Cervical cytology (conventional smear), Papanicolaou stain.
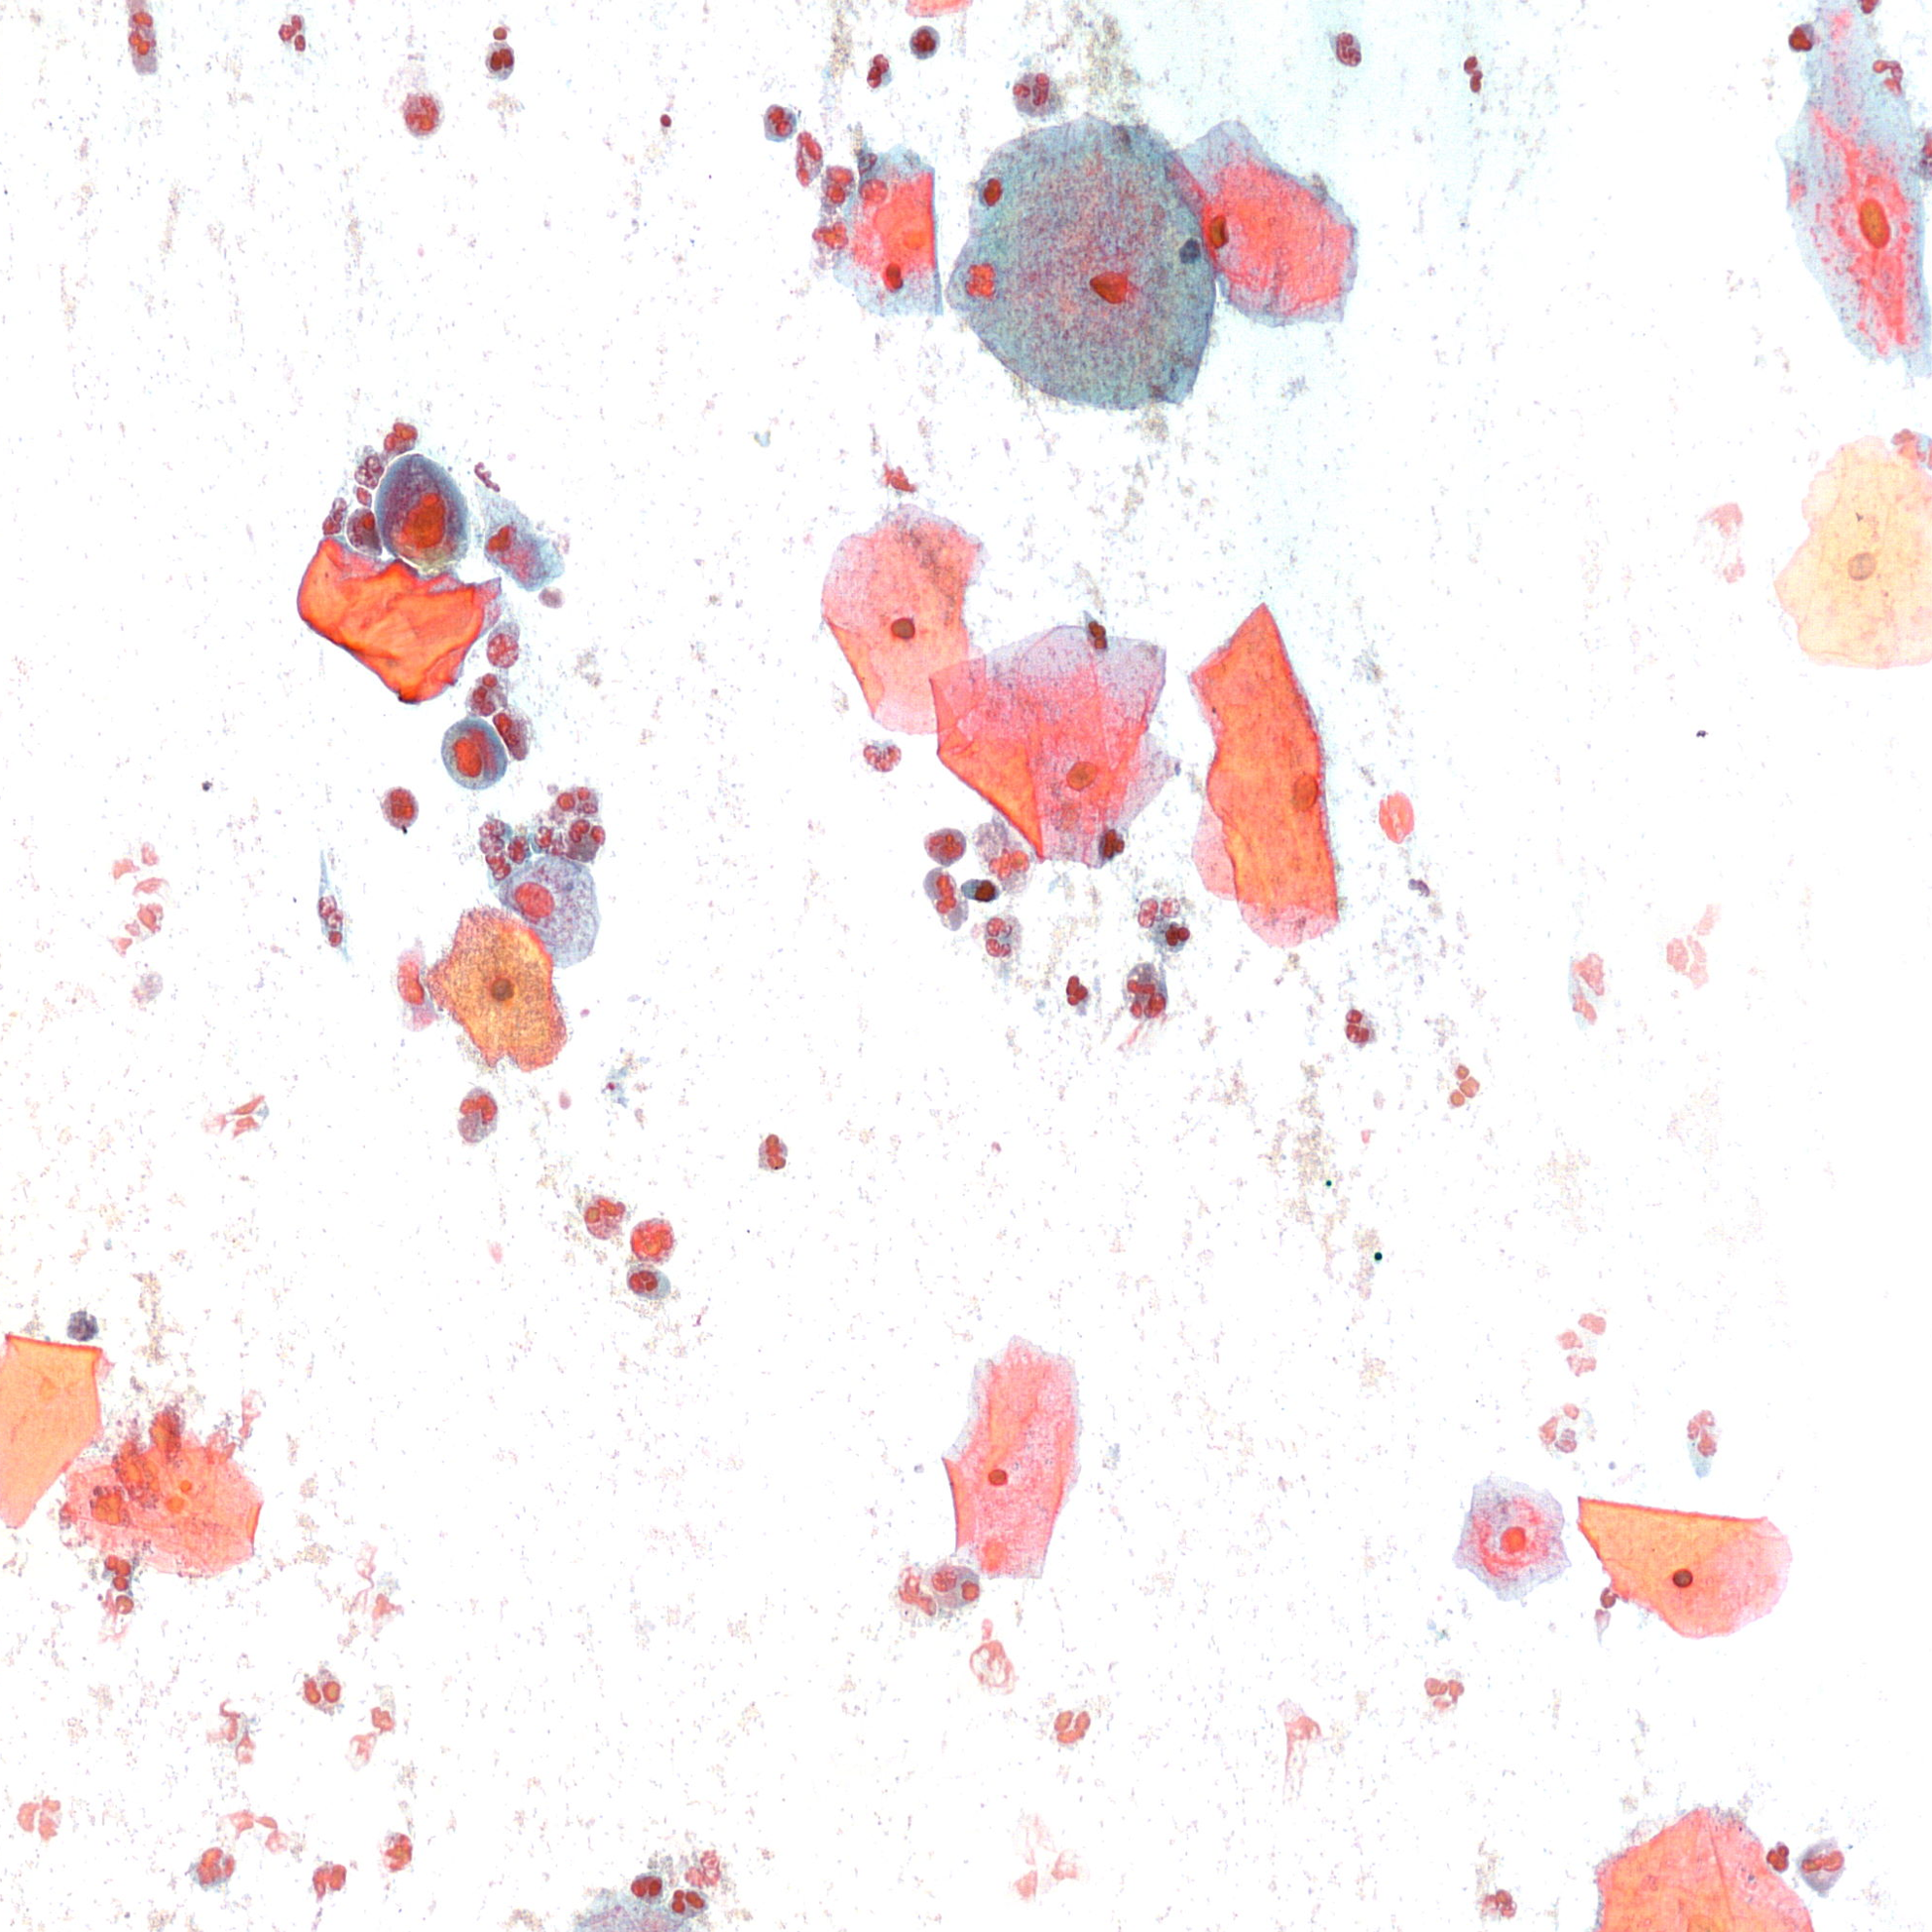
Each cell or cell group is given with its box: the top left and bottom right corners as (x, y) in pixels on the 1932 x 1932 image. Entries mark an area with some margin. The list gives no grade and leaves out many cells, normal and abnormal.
Normal, NILM: (0, 1334), (350, 1673); (1496, 1404), (1861, 1733)
Not interpretable: (729, 75), (1044, 377); (1818, 520), (1931, 756)